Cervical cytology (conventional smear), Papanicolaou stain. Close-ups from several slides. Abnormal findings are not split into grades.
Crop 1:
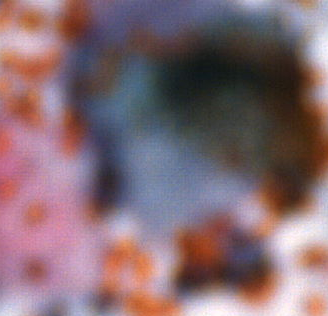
Screening result: not interpretable
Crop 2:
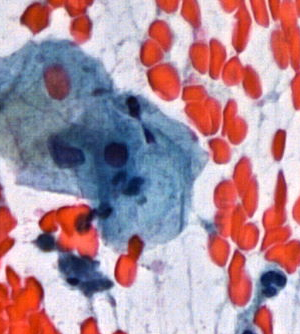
Screening result: negative for intraepithelial lesion or malignancy (NILM)
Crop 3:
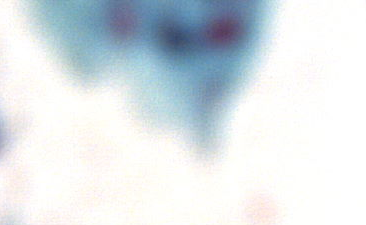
Screening result: not interpretable
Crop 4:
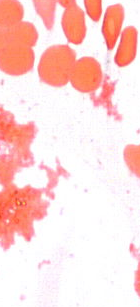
Screening result: not interpretable